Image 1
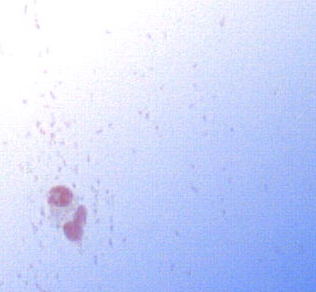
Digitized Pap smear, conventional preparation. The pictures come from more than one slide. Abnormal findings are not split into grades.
{"screening_result": "not interpretable"}
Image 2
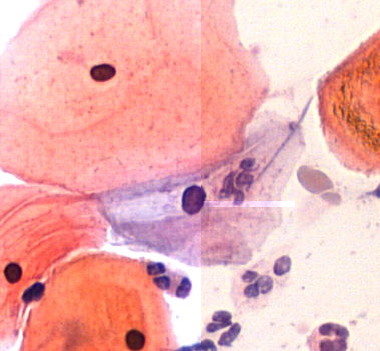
{"screening_result": "normal cells (NILM)"}
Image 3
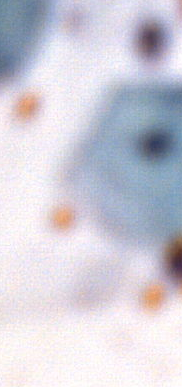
{"screening_result": "not interpretable"}
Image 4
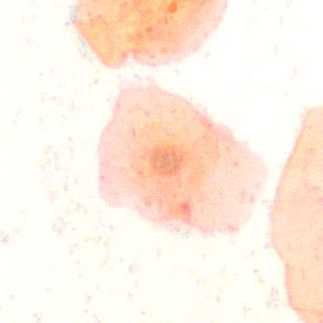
{"screening_result": "normal cells (NILM)"}
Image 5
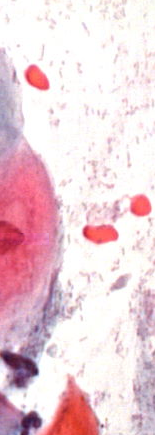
{"screening_result": "not interpretable"}
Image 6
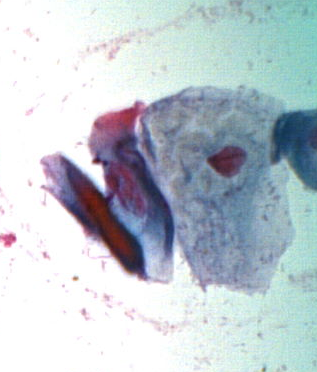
{"screening_result": "normal cells (NILM)"}